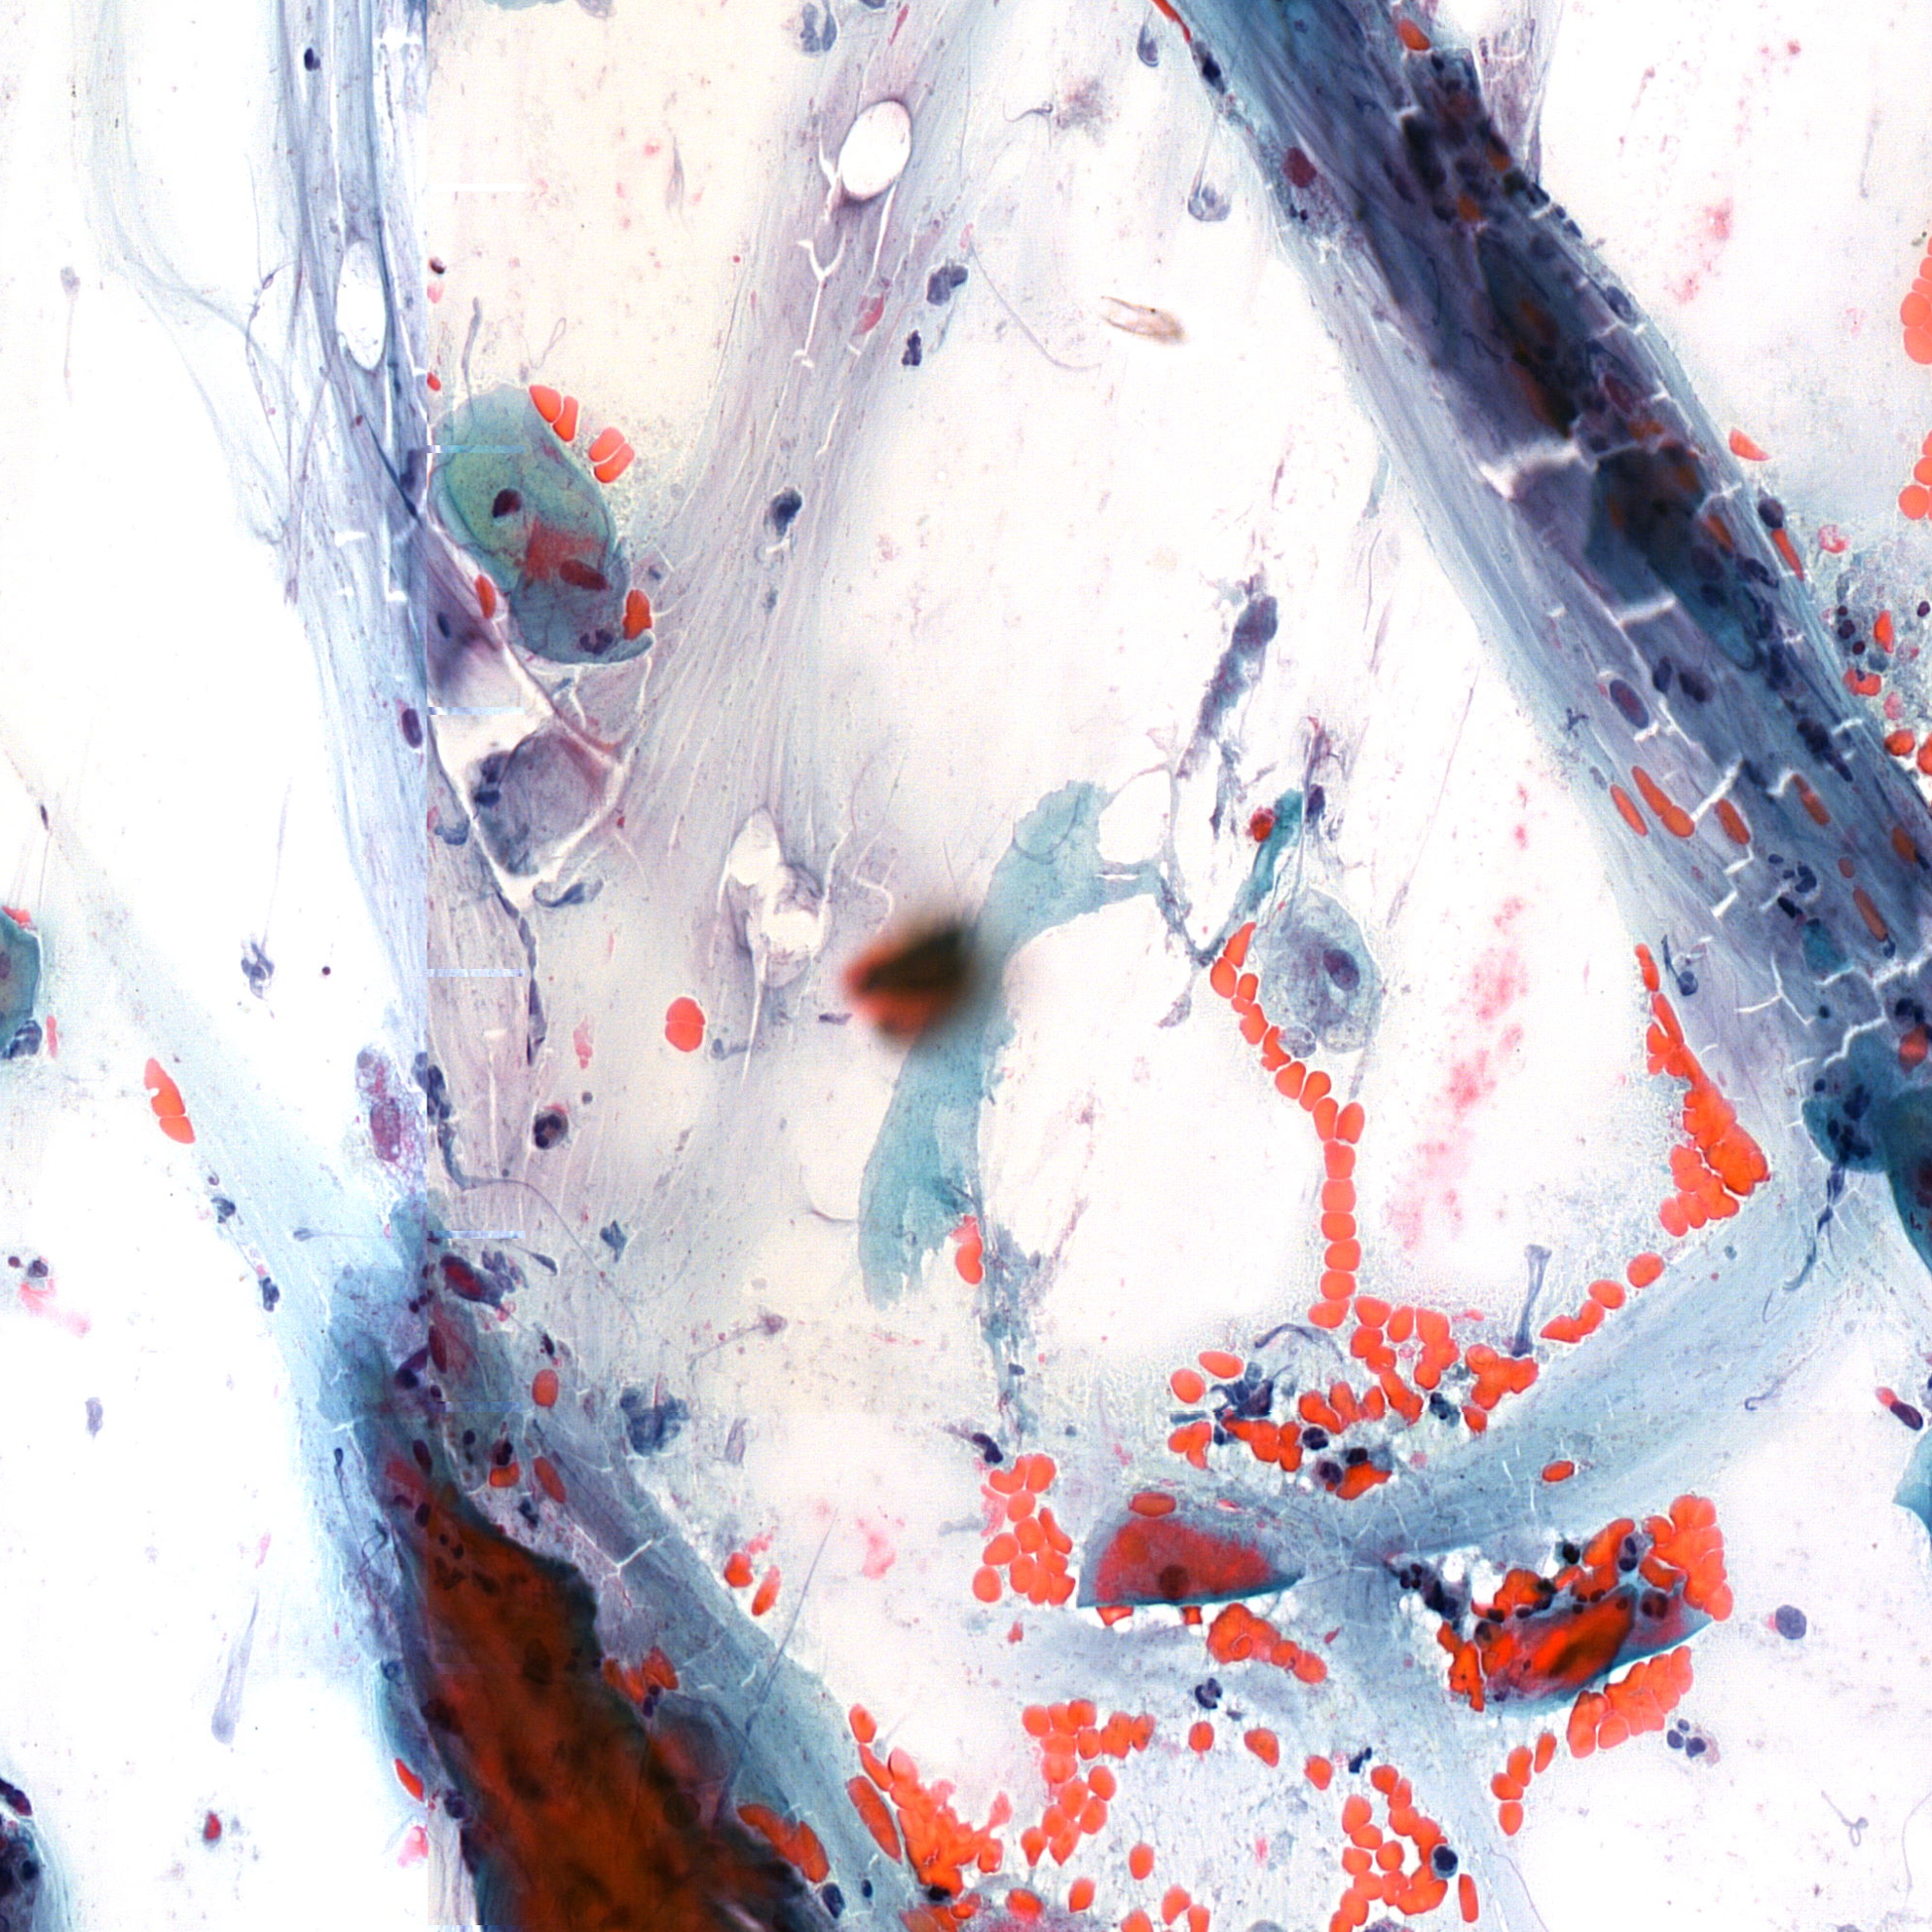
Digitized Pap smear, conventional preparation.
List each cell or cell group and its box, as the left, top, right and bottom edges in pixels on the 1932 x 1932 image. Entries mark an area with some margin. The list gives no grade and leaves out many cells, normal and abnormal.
1. Negative for intraepithelial lesion or malignancy (NILM): left=314, top=321, right=705, bottom=684
2. Abnormal epithelial cells: left=199, top=1148, right=533, bottom=1559